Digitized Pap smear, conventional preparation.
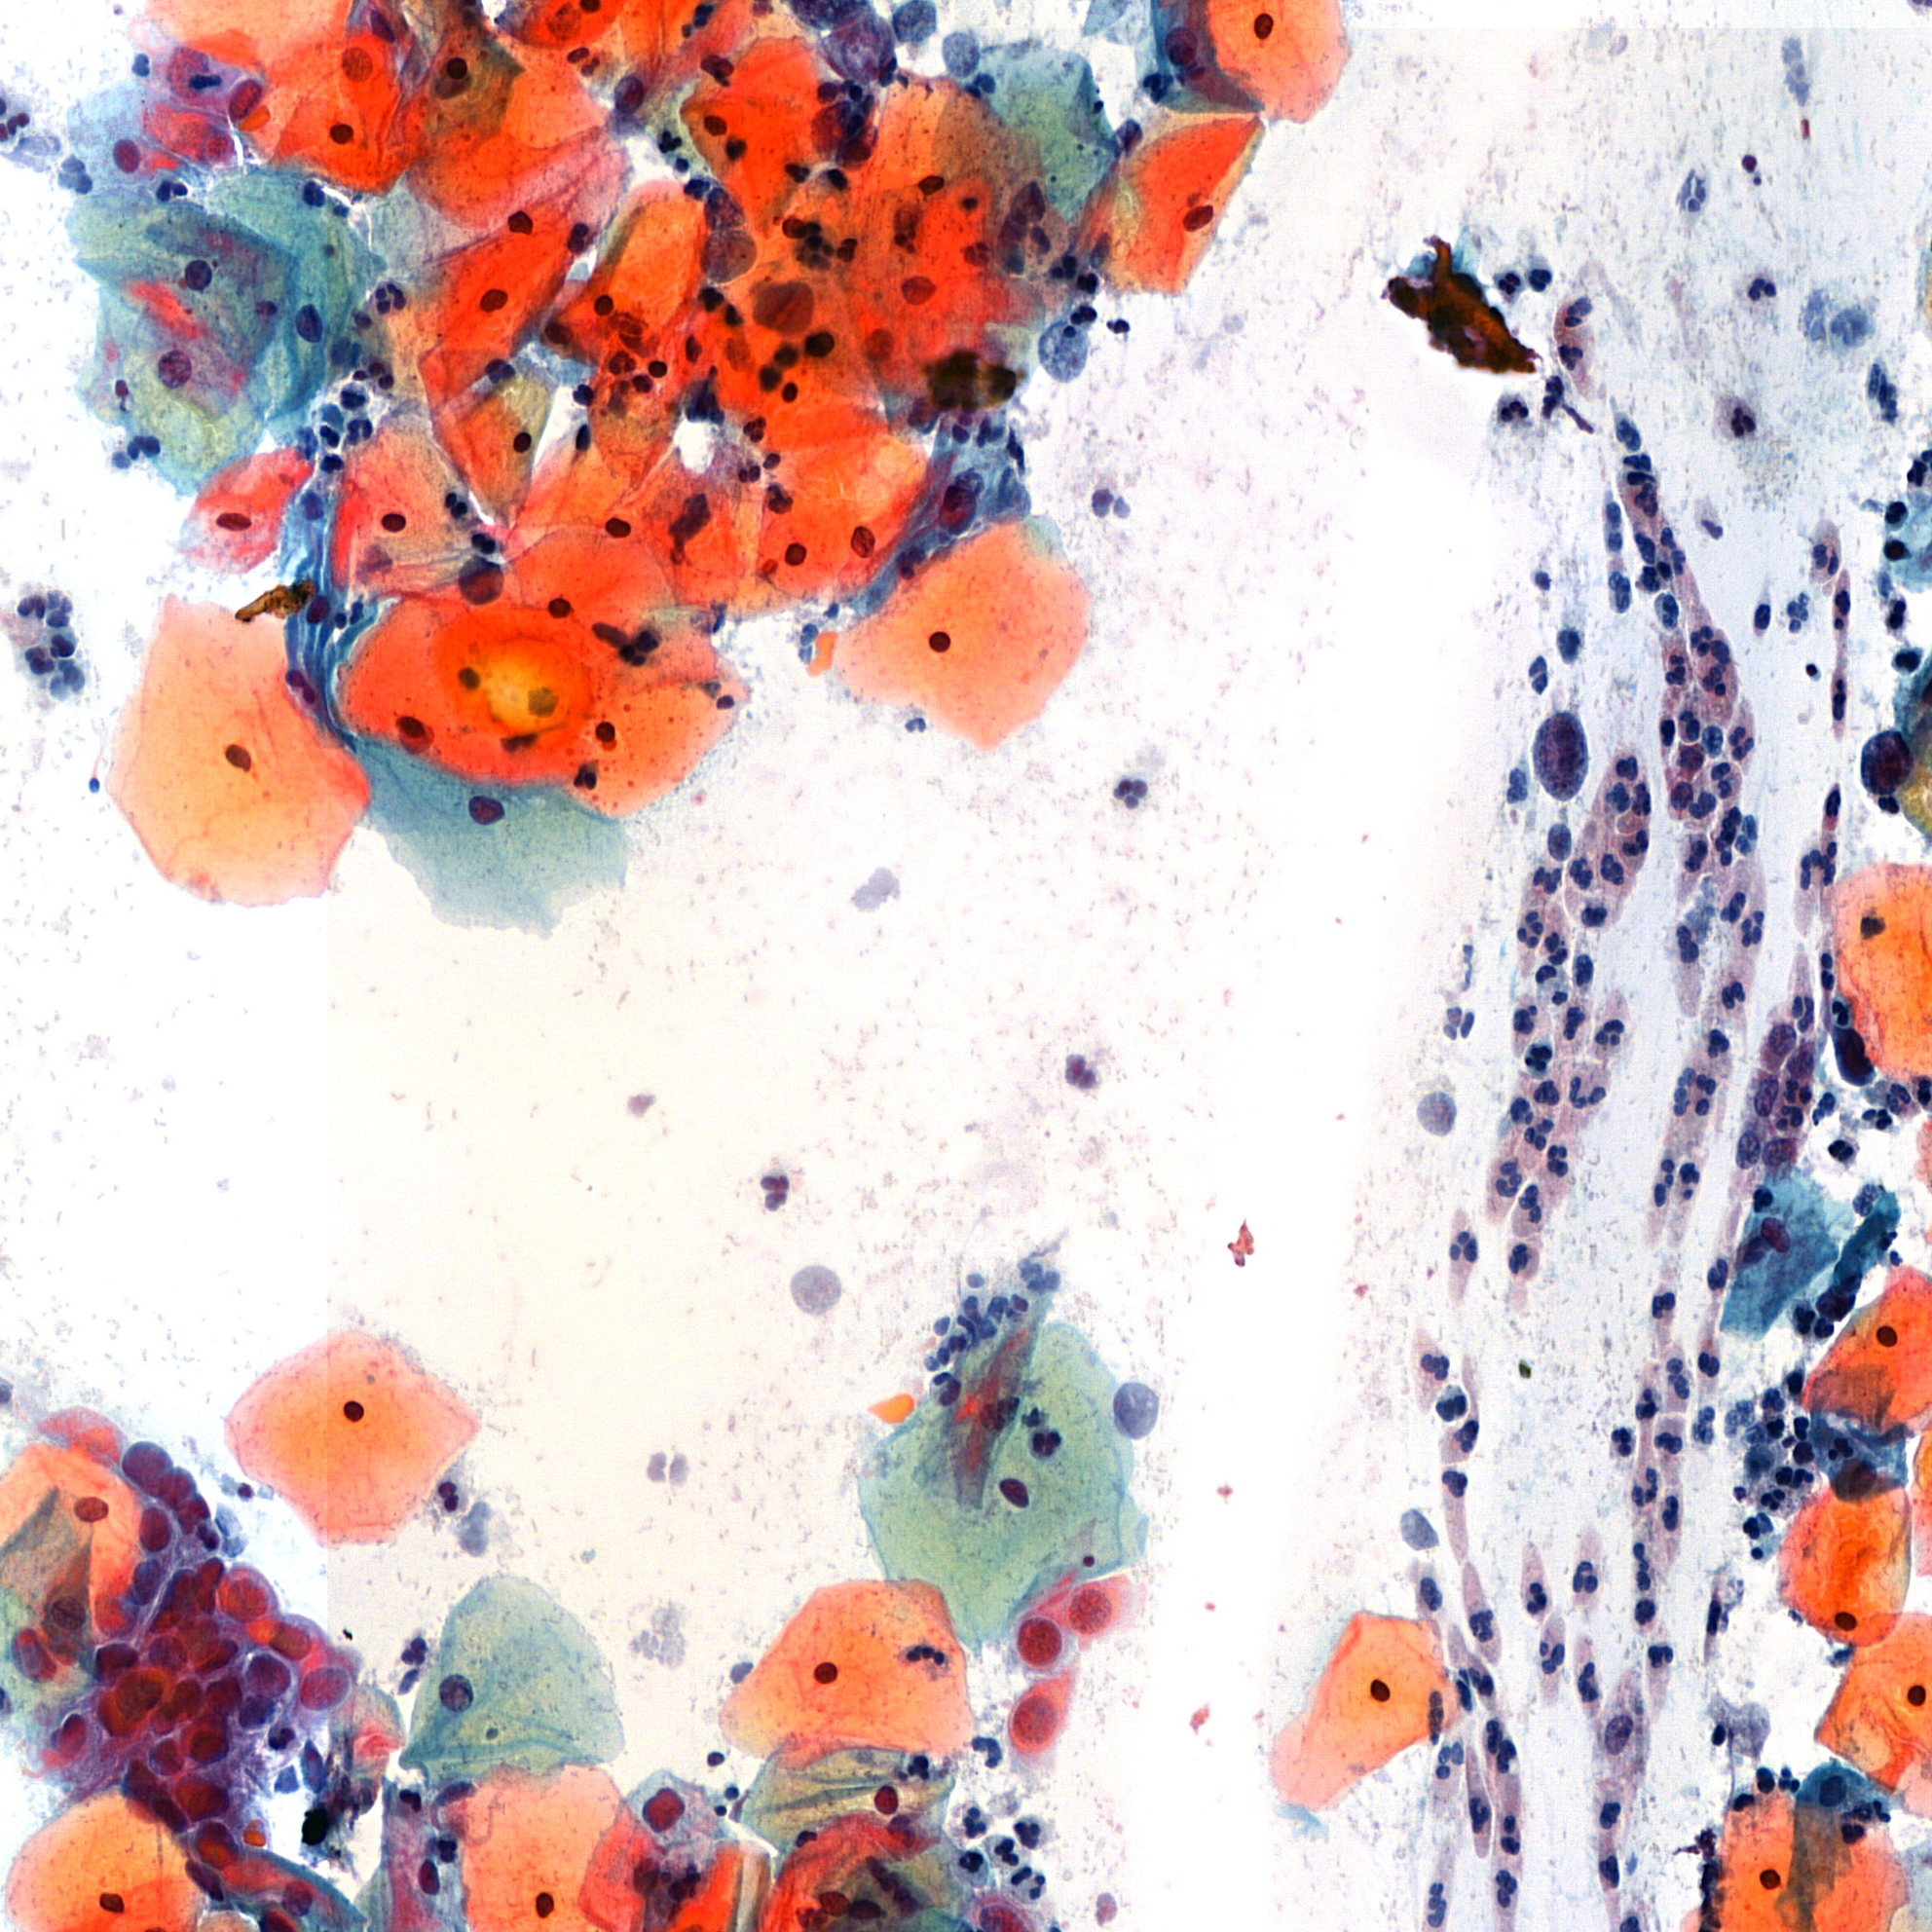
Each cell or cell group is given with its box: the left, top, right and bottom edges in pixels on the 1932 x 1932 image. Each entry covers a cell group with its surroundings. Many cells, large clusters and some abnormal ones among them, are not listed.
Not suitable for evaluation at left=1795, top=597, right=1932, bottom=910